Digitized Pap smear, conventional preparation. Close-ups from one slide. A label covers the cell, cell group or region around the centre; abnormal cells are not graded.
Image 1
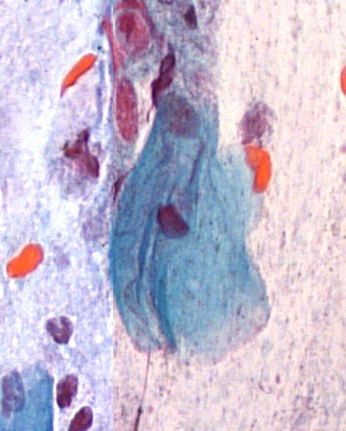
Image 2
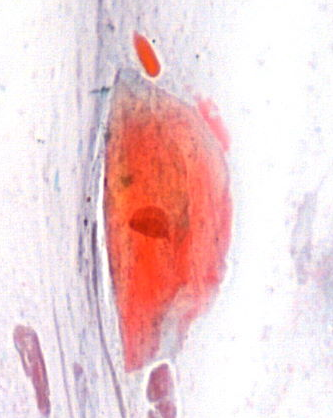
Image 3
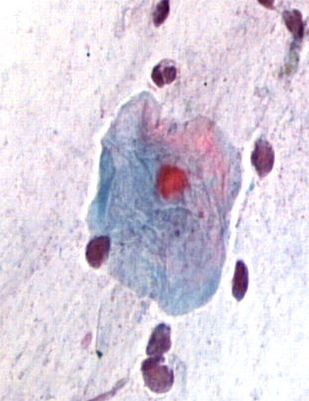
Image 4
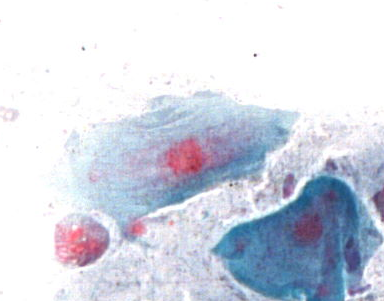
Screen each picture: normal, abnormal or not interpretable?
Image 1: normal cells (NILM)
Image 2: normal cells (NILM)
Image 3: normal cells (NILM)
Image 4: normal cells (NILM)